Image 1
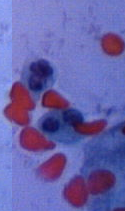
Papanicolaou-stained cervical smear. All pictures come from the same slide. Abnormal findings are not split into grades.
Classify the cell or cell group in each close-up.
Not interpretable.
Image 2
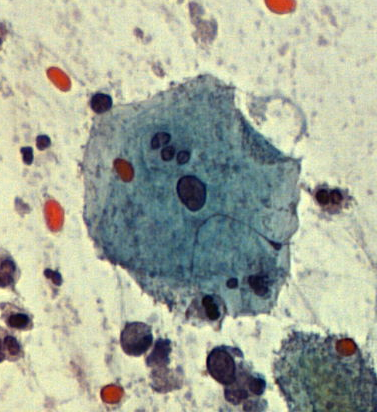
Normal, NILM.
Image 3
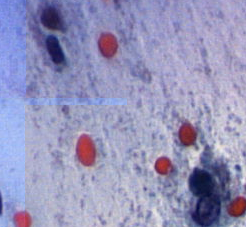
Interpretation: not interpretable.
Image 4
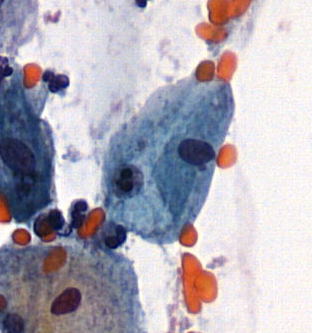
Classified as normal, NILM.
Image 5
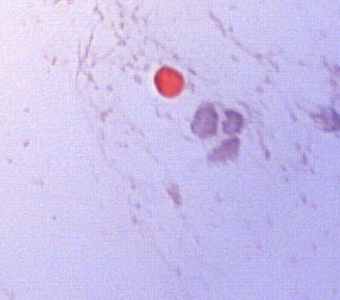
Classified as not interpretable.
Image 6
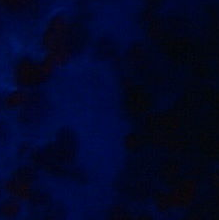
Read as not interpretable.
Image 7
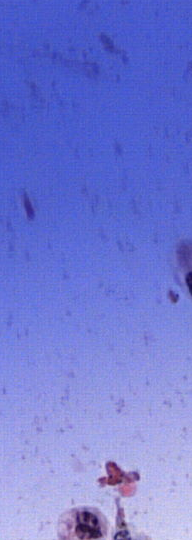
Classified as not interpretable.
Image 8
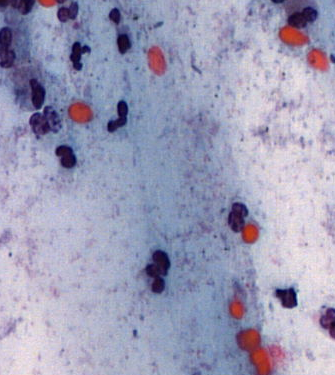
Seen here: not interpretable.